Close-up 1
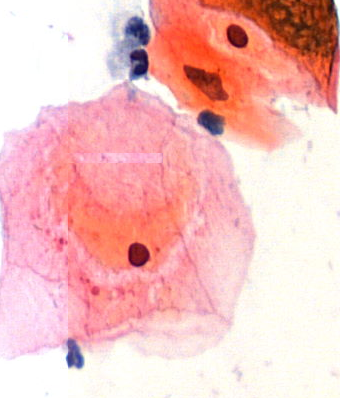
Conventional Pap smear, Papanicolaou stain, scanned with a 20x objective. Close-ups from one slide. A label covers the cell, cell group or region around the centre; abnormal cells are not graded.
Interpretation: normal cells (NILM).
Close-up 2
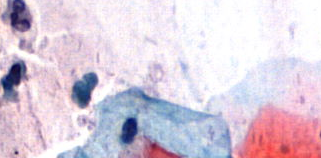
Classified as not interpretable.
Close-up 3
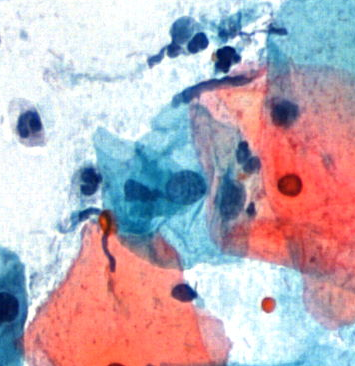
Interpretation: normal cells (NILM).